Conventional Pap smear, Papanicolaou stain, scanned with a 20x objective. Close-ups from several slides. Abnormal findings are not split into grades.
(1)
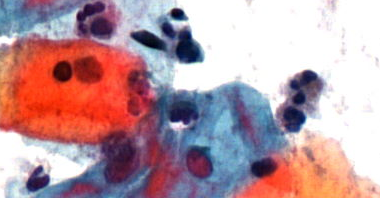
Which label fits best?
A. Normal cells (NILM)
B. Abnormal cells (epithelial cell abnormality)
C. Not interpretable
A. Normal cells (NILM)
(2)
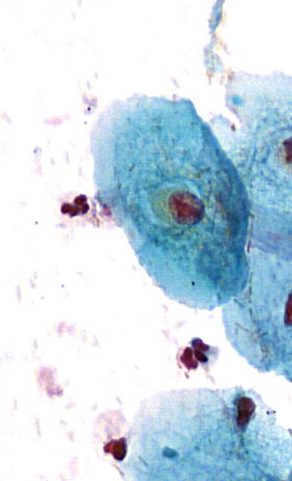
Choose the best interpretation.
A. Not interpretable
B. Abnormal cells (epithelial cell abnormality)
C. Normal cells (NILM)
C. Normal cells (NILM)